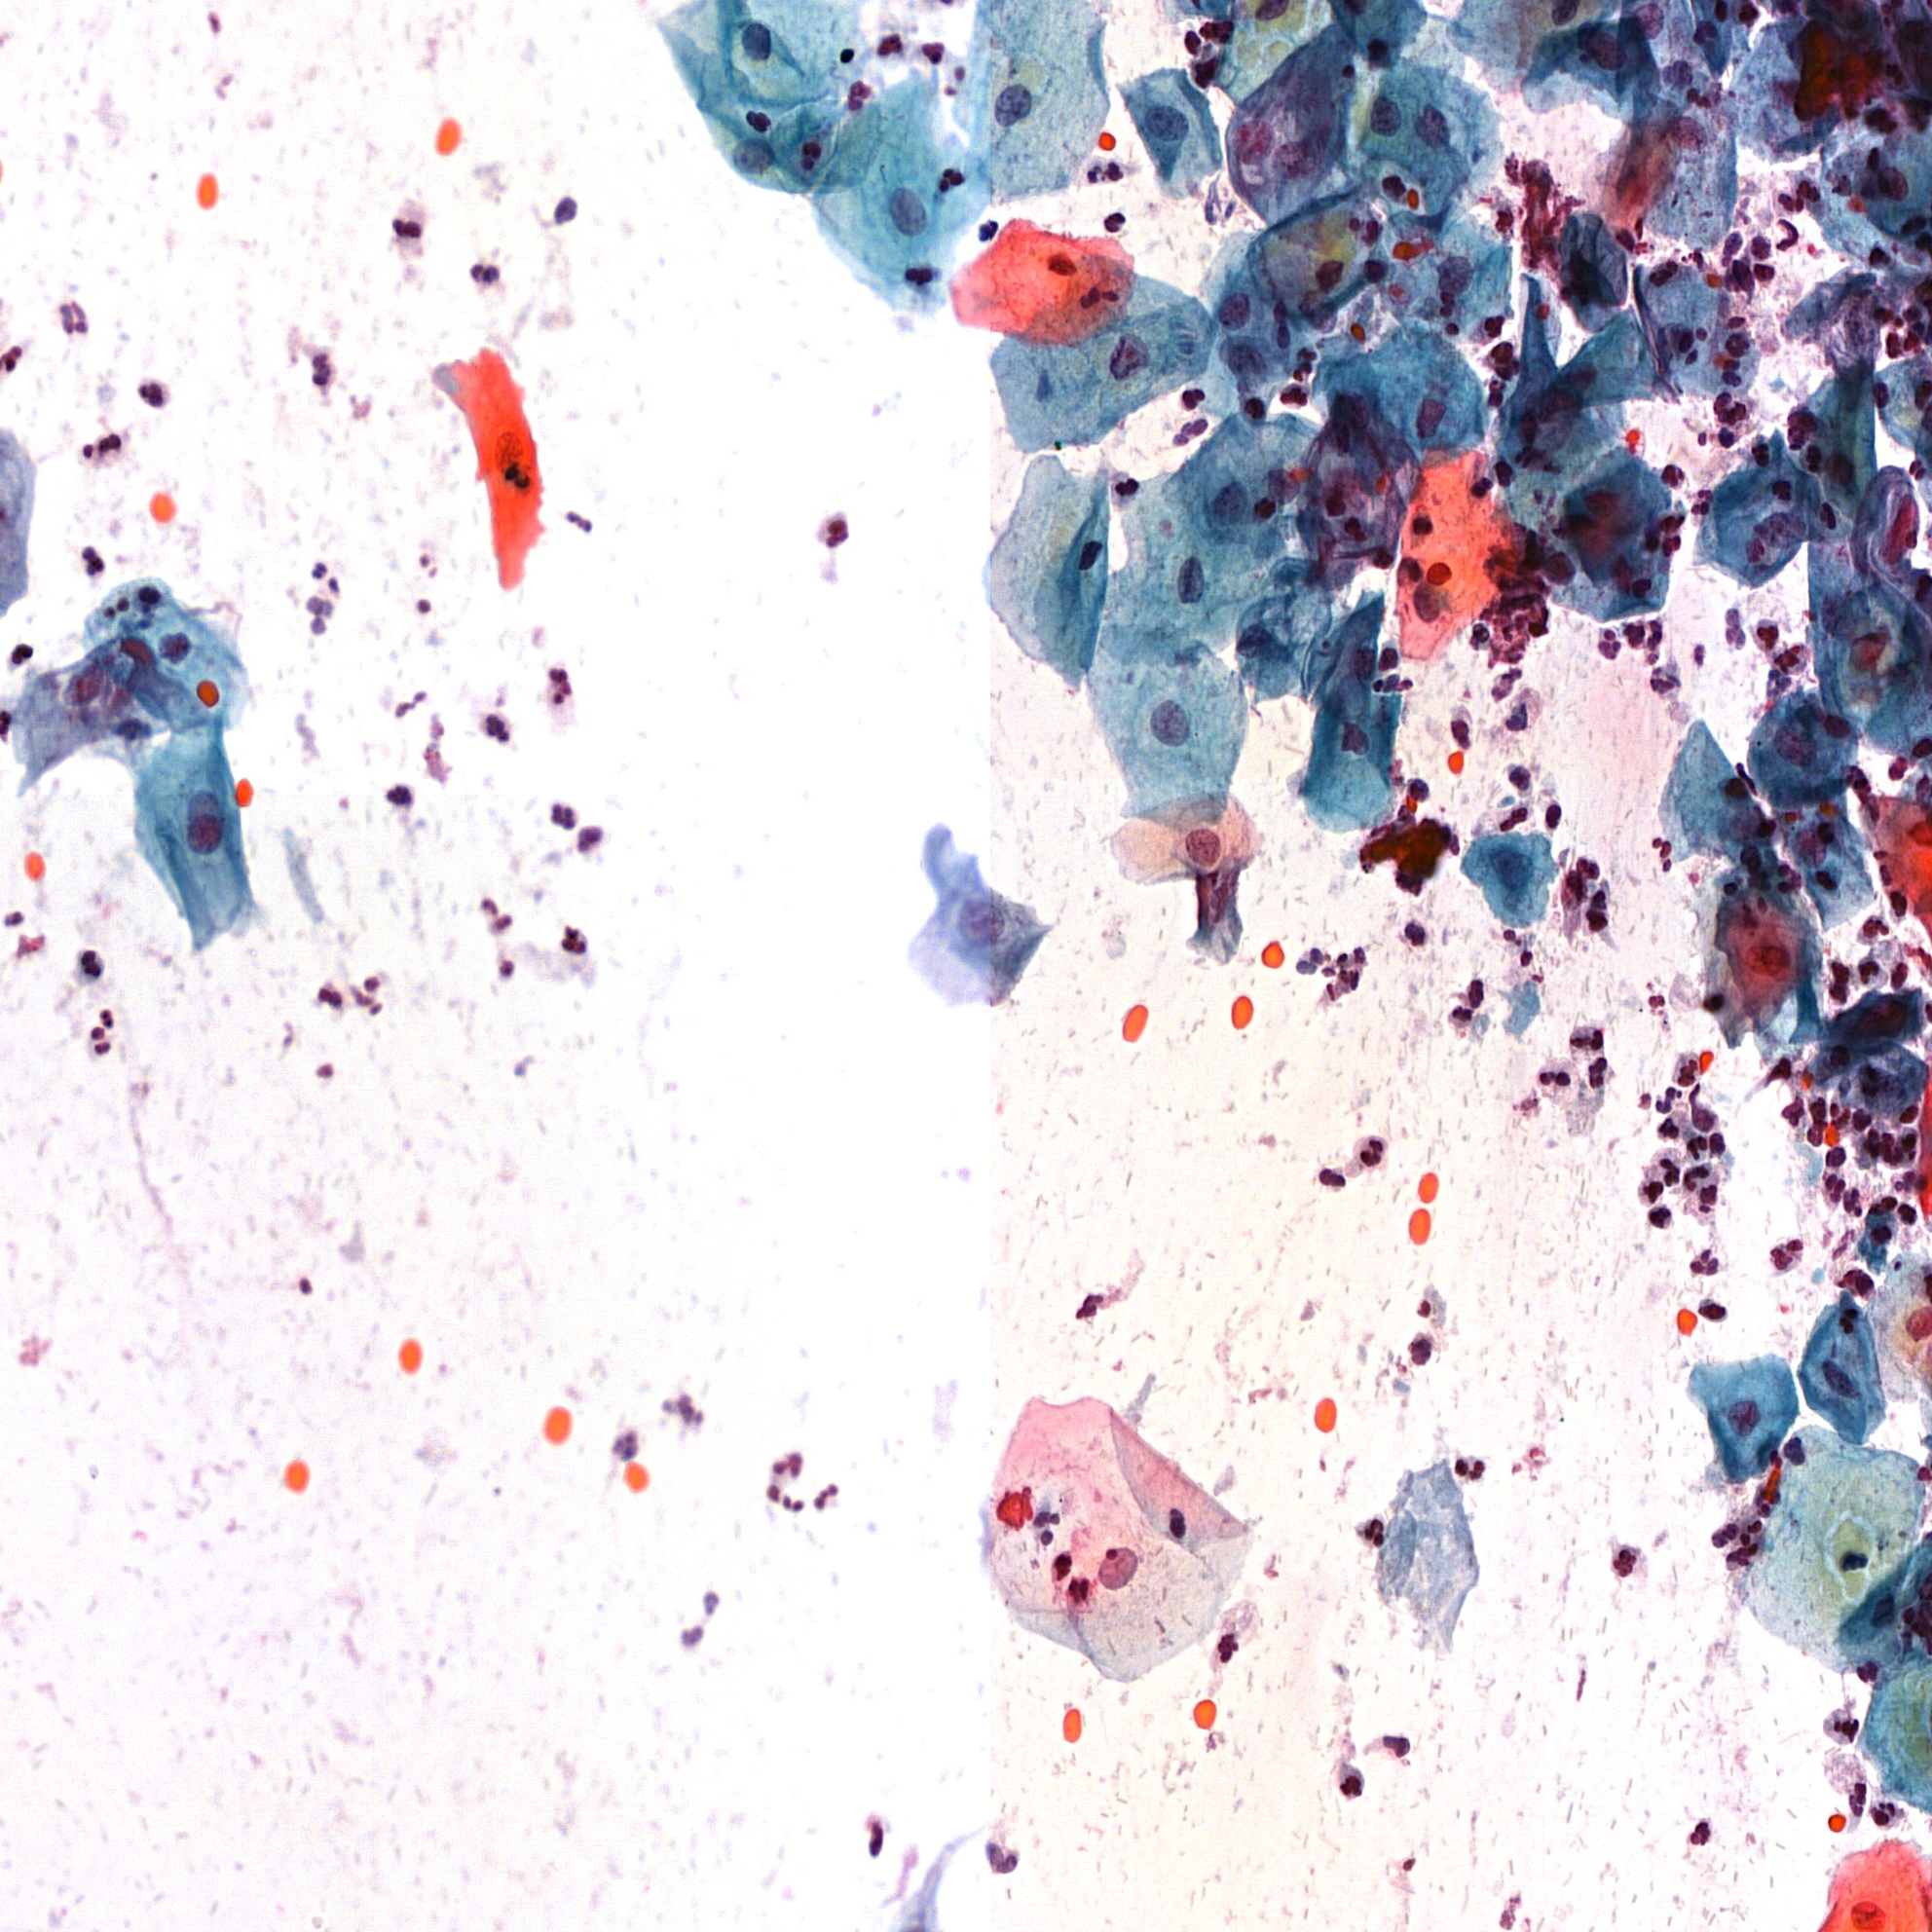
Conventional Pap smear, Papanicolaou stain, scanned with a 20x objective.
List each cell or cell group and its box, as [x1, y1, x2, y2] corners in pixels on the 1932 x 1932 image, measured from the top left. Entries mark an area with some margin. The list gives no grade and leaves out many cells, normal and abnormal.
- [1372, 0, 1696, 168]: epithelial cell abnormality
- [1045, 0, 1298, 261]: epithelial cell abnormality
- [1243, 219, 1571, 557]: normal cells (NILM)
- [828, 753, 1129, 1087]: normal cells (NILM)